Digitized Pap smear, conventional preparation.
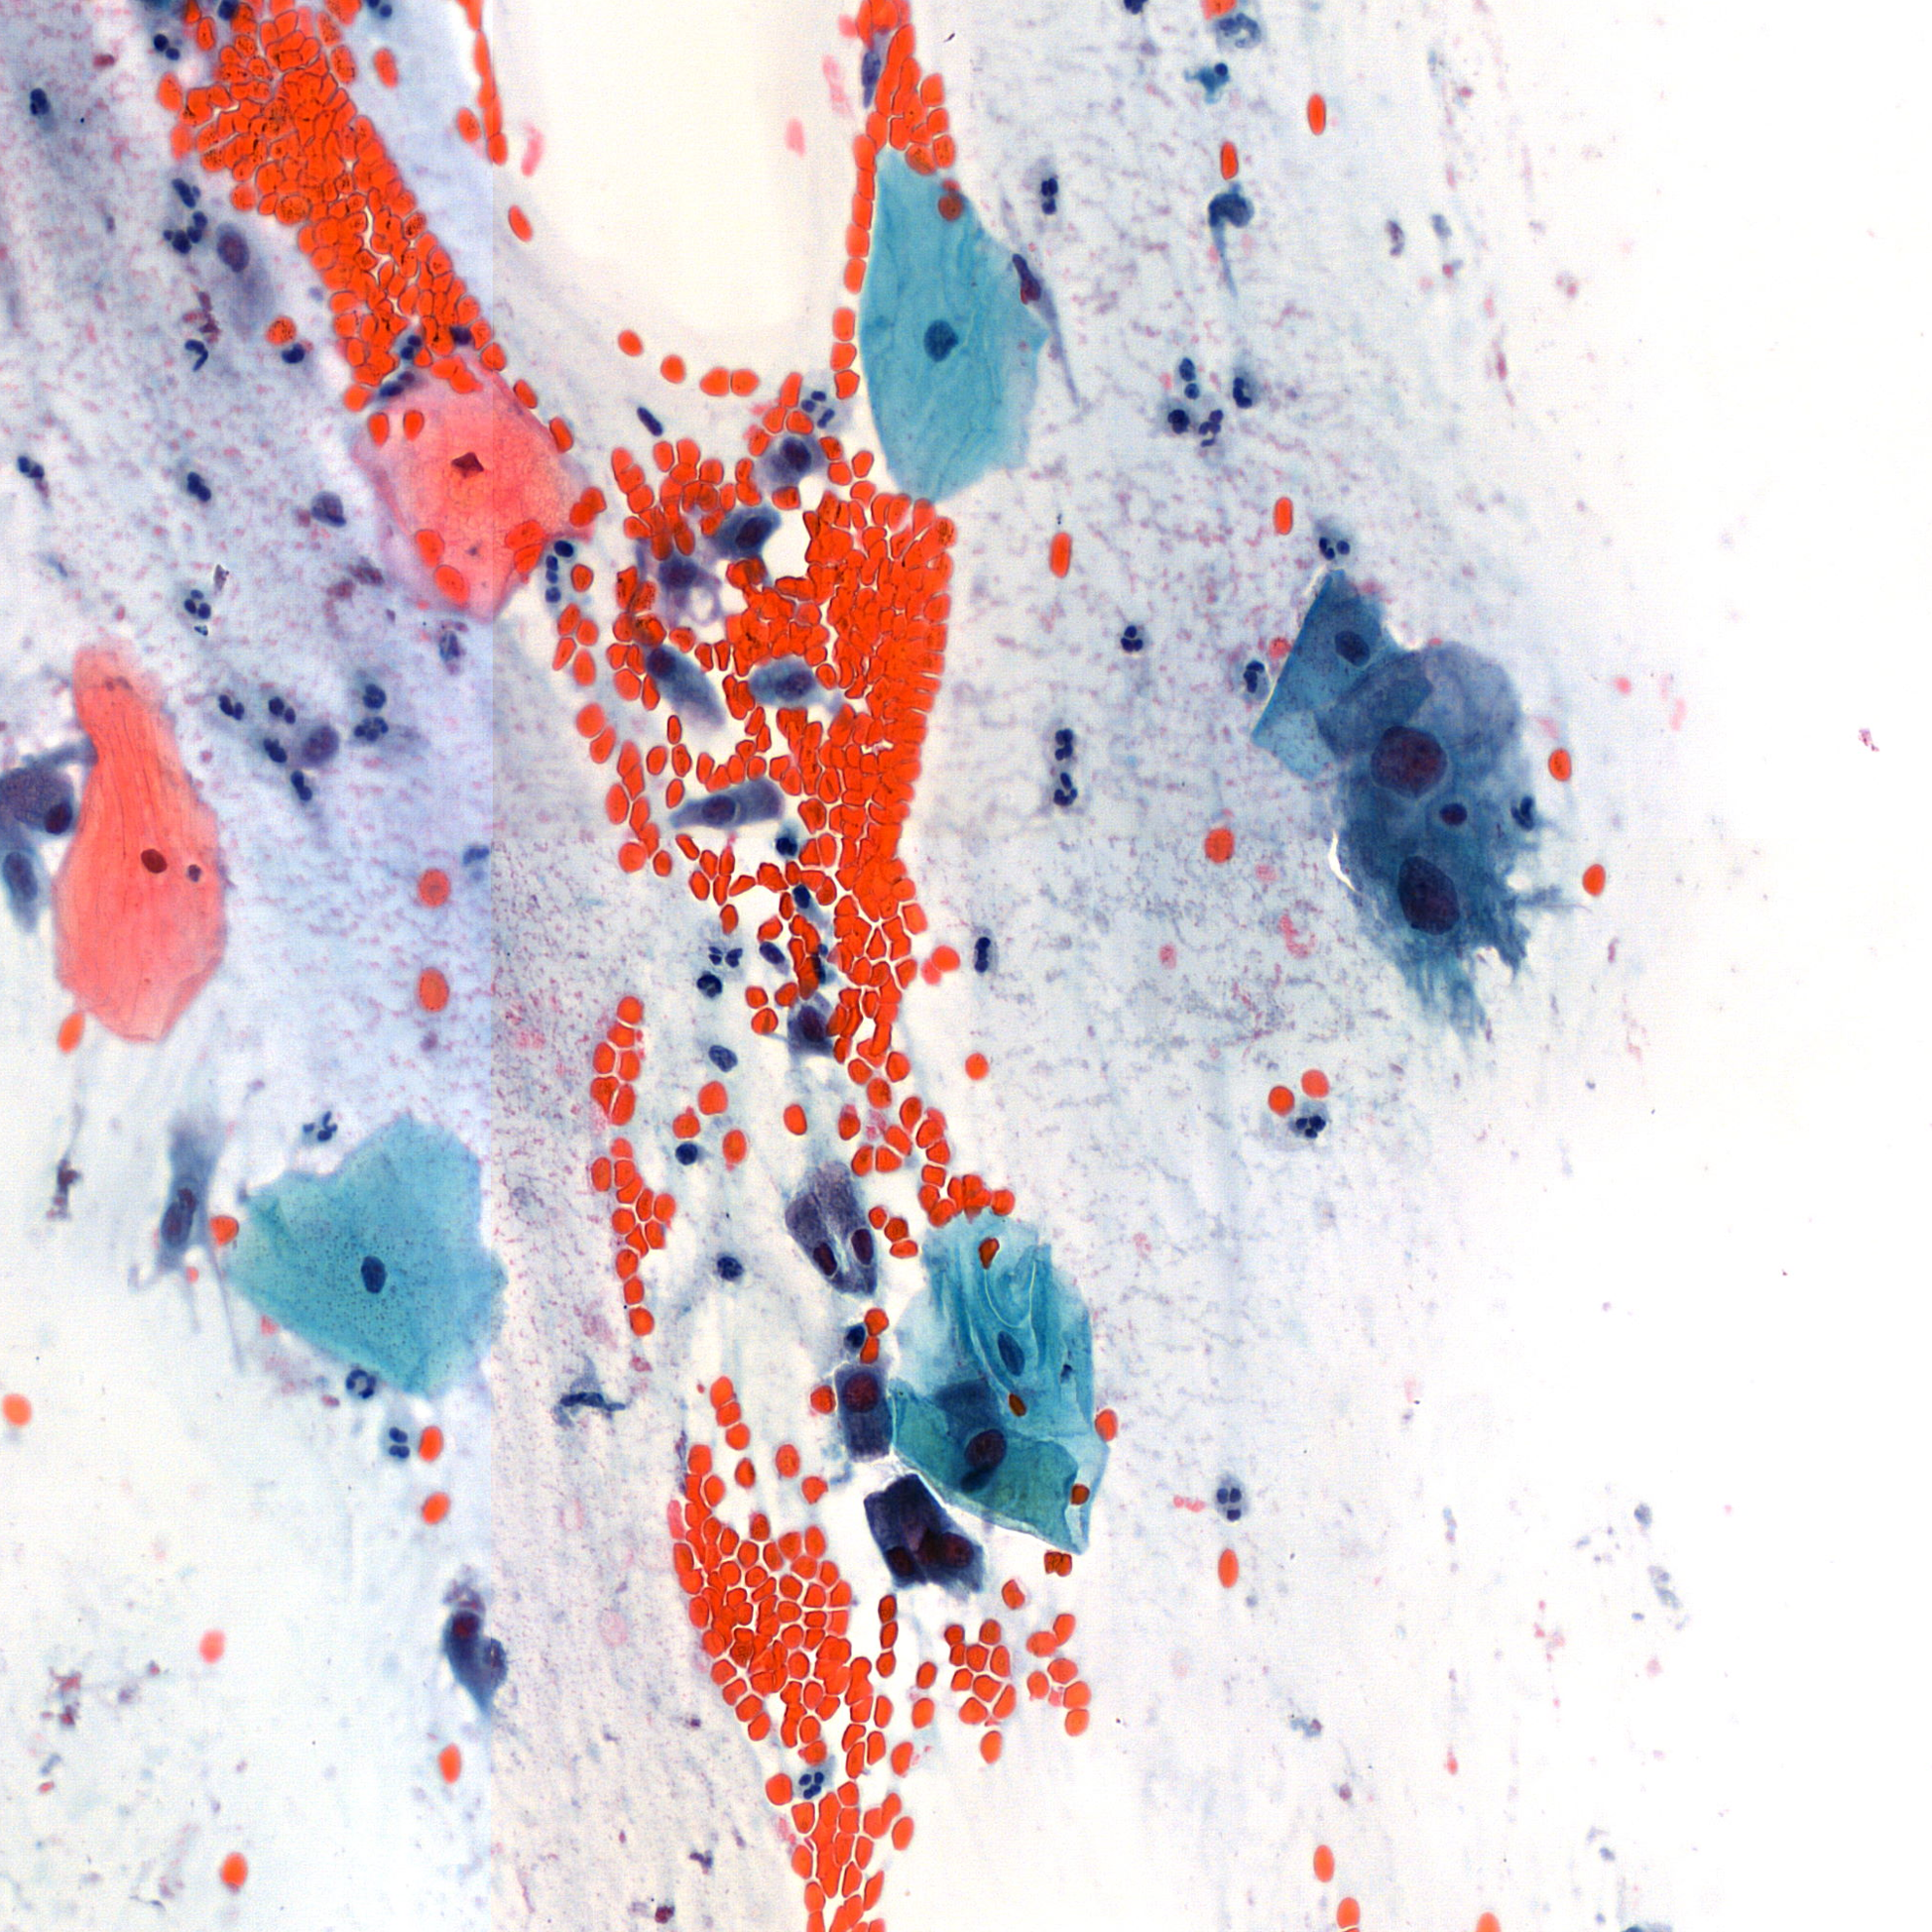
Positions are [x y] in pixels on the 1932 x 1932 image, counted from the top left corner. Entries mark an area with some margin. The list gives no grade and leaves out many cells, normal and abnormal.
Epithelial cell abnormality: [1393 806]; [970 1389]
Normal cells (NILM): [959 342]; [539 534]; [165 850]; [712 882]; [364 1253]; [797 1642]; [481 1662]